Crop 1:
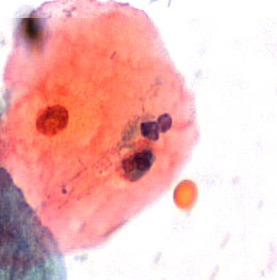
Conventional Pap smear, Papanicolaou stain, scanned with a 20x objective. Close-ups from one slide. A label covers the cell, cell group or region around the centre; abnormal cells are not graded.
Read as normal cells (NILM).
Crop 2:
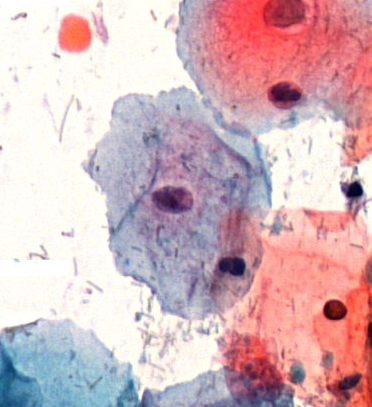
Read as normal cells (NILM).
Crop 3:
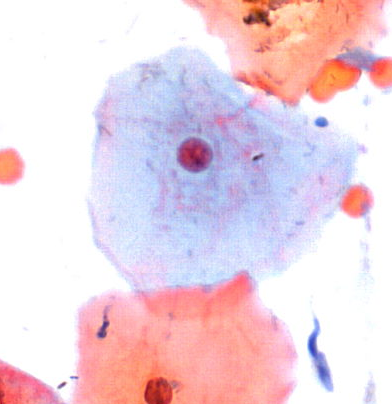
Classified as normal cells (NILM).
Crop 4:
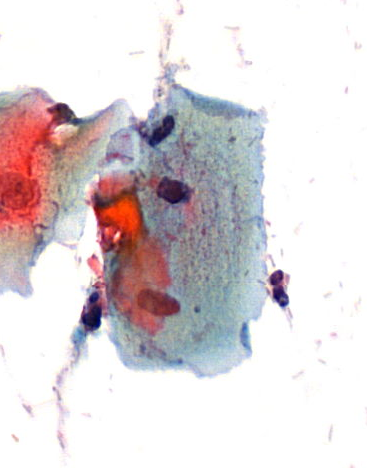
Read as normal cells (NILM).
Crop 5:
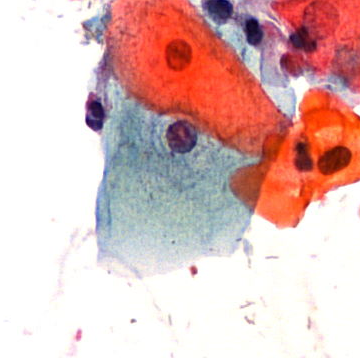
Interpretation: normal cells (NILM).